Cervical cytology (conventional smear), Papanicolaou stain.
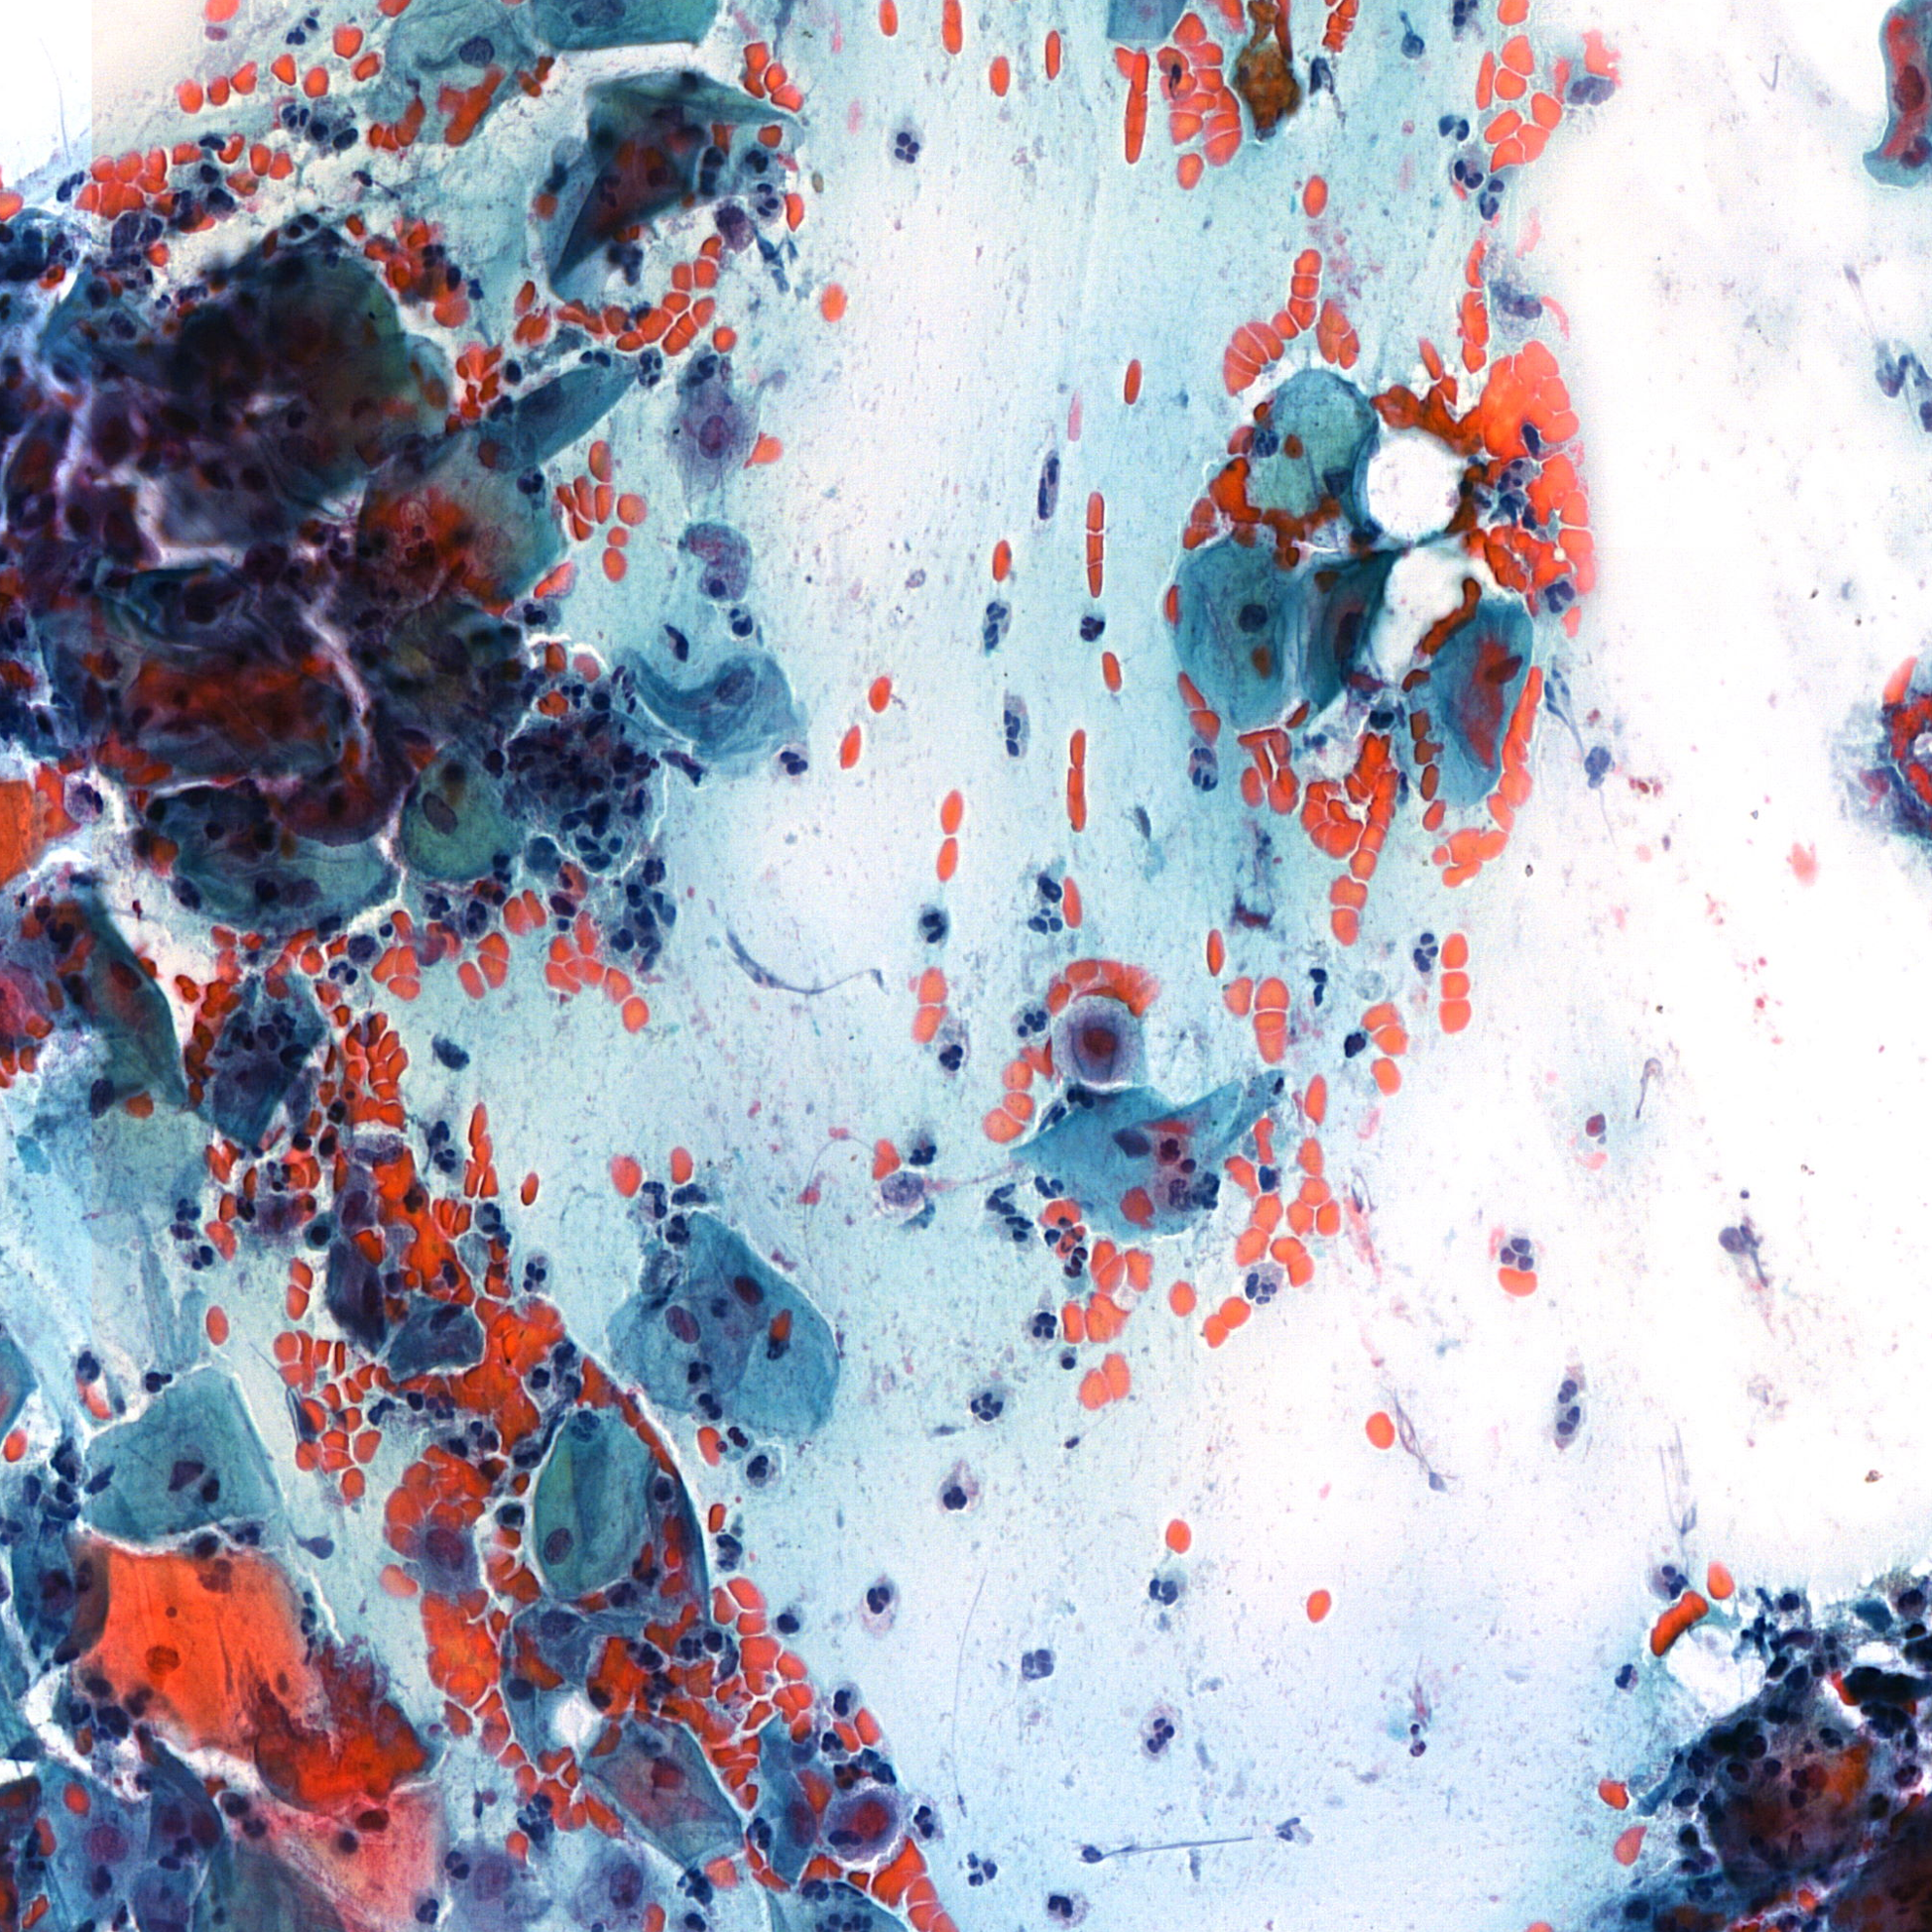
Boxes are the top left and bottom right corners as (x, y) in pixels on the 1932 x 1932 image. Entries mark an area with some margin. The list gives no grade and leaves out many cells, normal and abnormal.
Epithelial cell abnormality: (70, 697), (520, 1021)
Negative for intraepithelial lesion or malignancy (NILM): (941, 1008), (1263, 1302)
Not suitable for evaluation: (495, 0), (755, 221)